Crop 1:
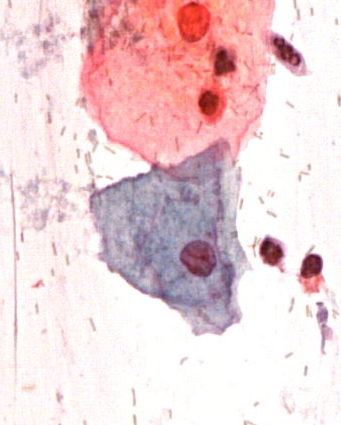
Conventional Pap smear, Papanicolaou stain, scanned with a 20x objective.
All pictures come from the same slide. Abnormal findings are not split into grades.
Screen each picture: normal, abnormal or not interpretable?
Interpretation: normal cells (NILM).
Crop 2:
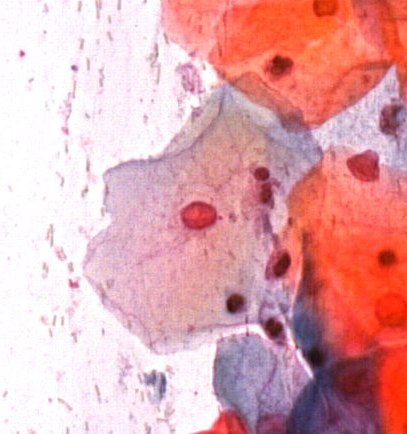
Classified as normal cells (NILM).
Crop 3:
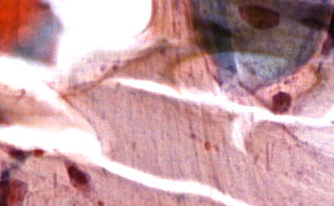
Read as not suitable for evaluation.
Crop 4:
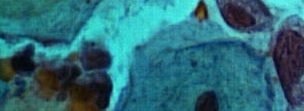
Read as not suitable for evaluation.
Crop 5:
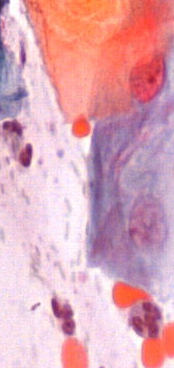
Read as not suitable for evaluation.
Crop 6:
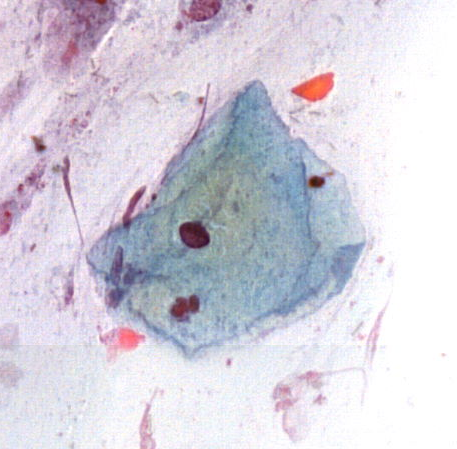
Read as normal cells (NILM).
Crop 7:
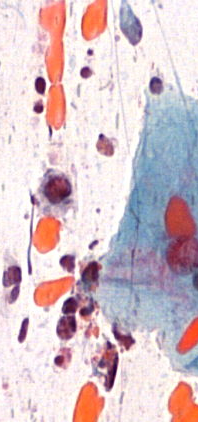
Classified as not suitable for evaluation.
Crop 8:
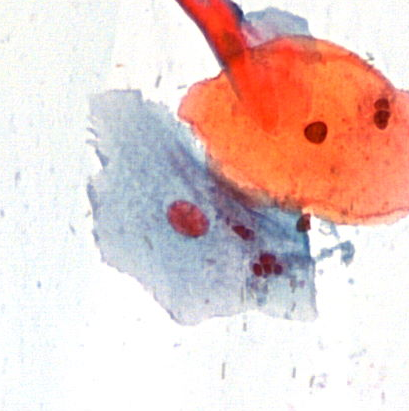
Seen here: normal cells (NILM).